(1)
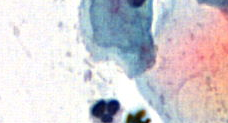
Digitized Pap smear, conventional preparation.
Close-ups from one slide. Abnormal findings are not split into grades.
{"screening_result": "not interpretable"}
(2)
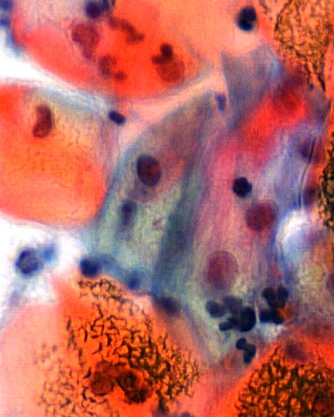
{"screening_result": "not interpretable"}
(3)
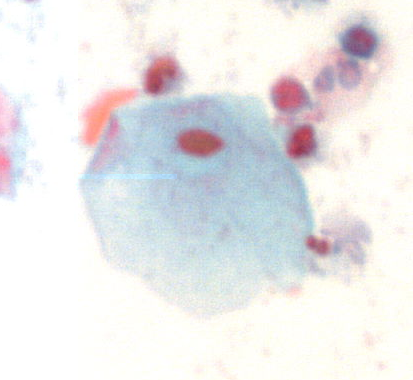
{"screening_result": "normal cells (NILM)"}
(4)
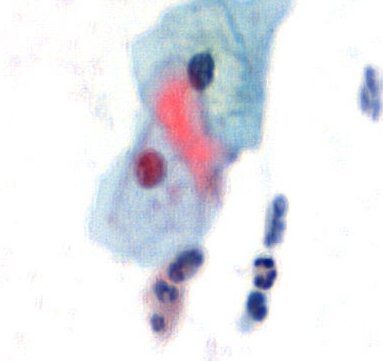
{"screening_result": "not interpretable"}
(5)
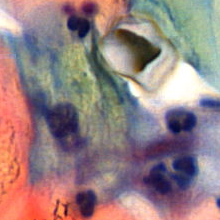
{"screening_result": "not interpretable"}